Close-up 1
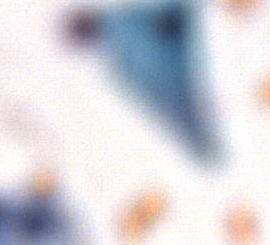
Digitized Pap smear, conventional preparation.
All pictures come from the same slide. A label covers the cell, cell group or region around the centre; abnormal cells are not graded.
Interpretation: not interpretable.
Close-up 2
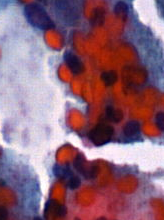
Classified as not interpretable.
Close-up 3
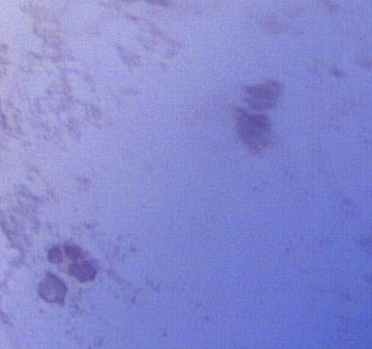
Read as not interpretable.
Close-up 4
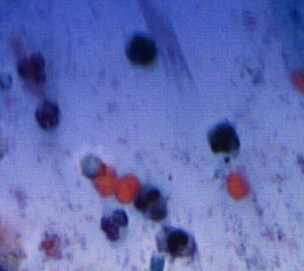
Interpretation: not interpretable.